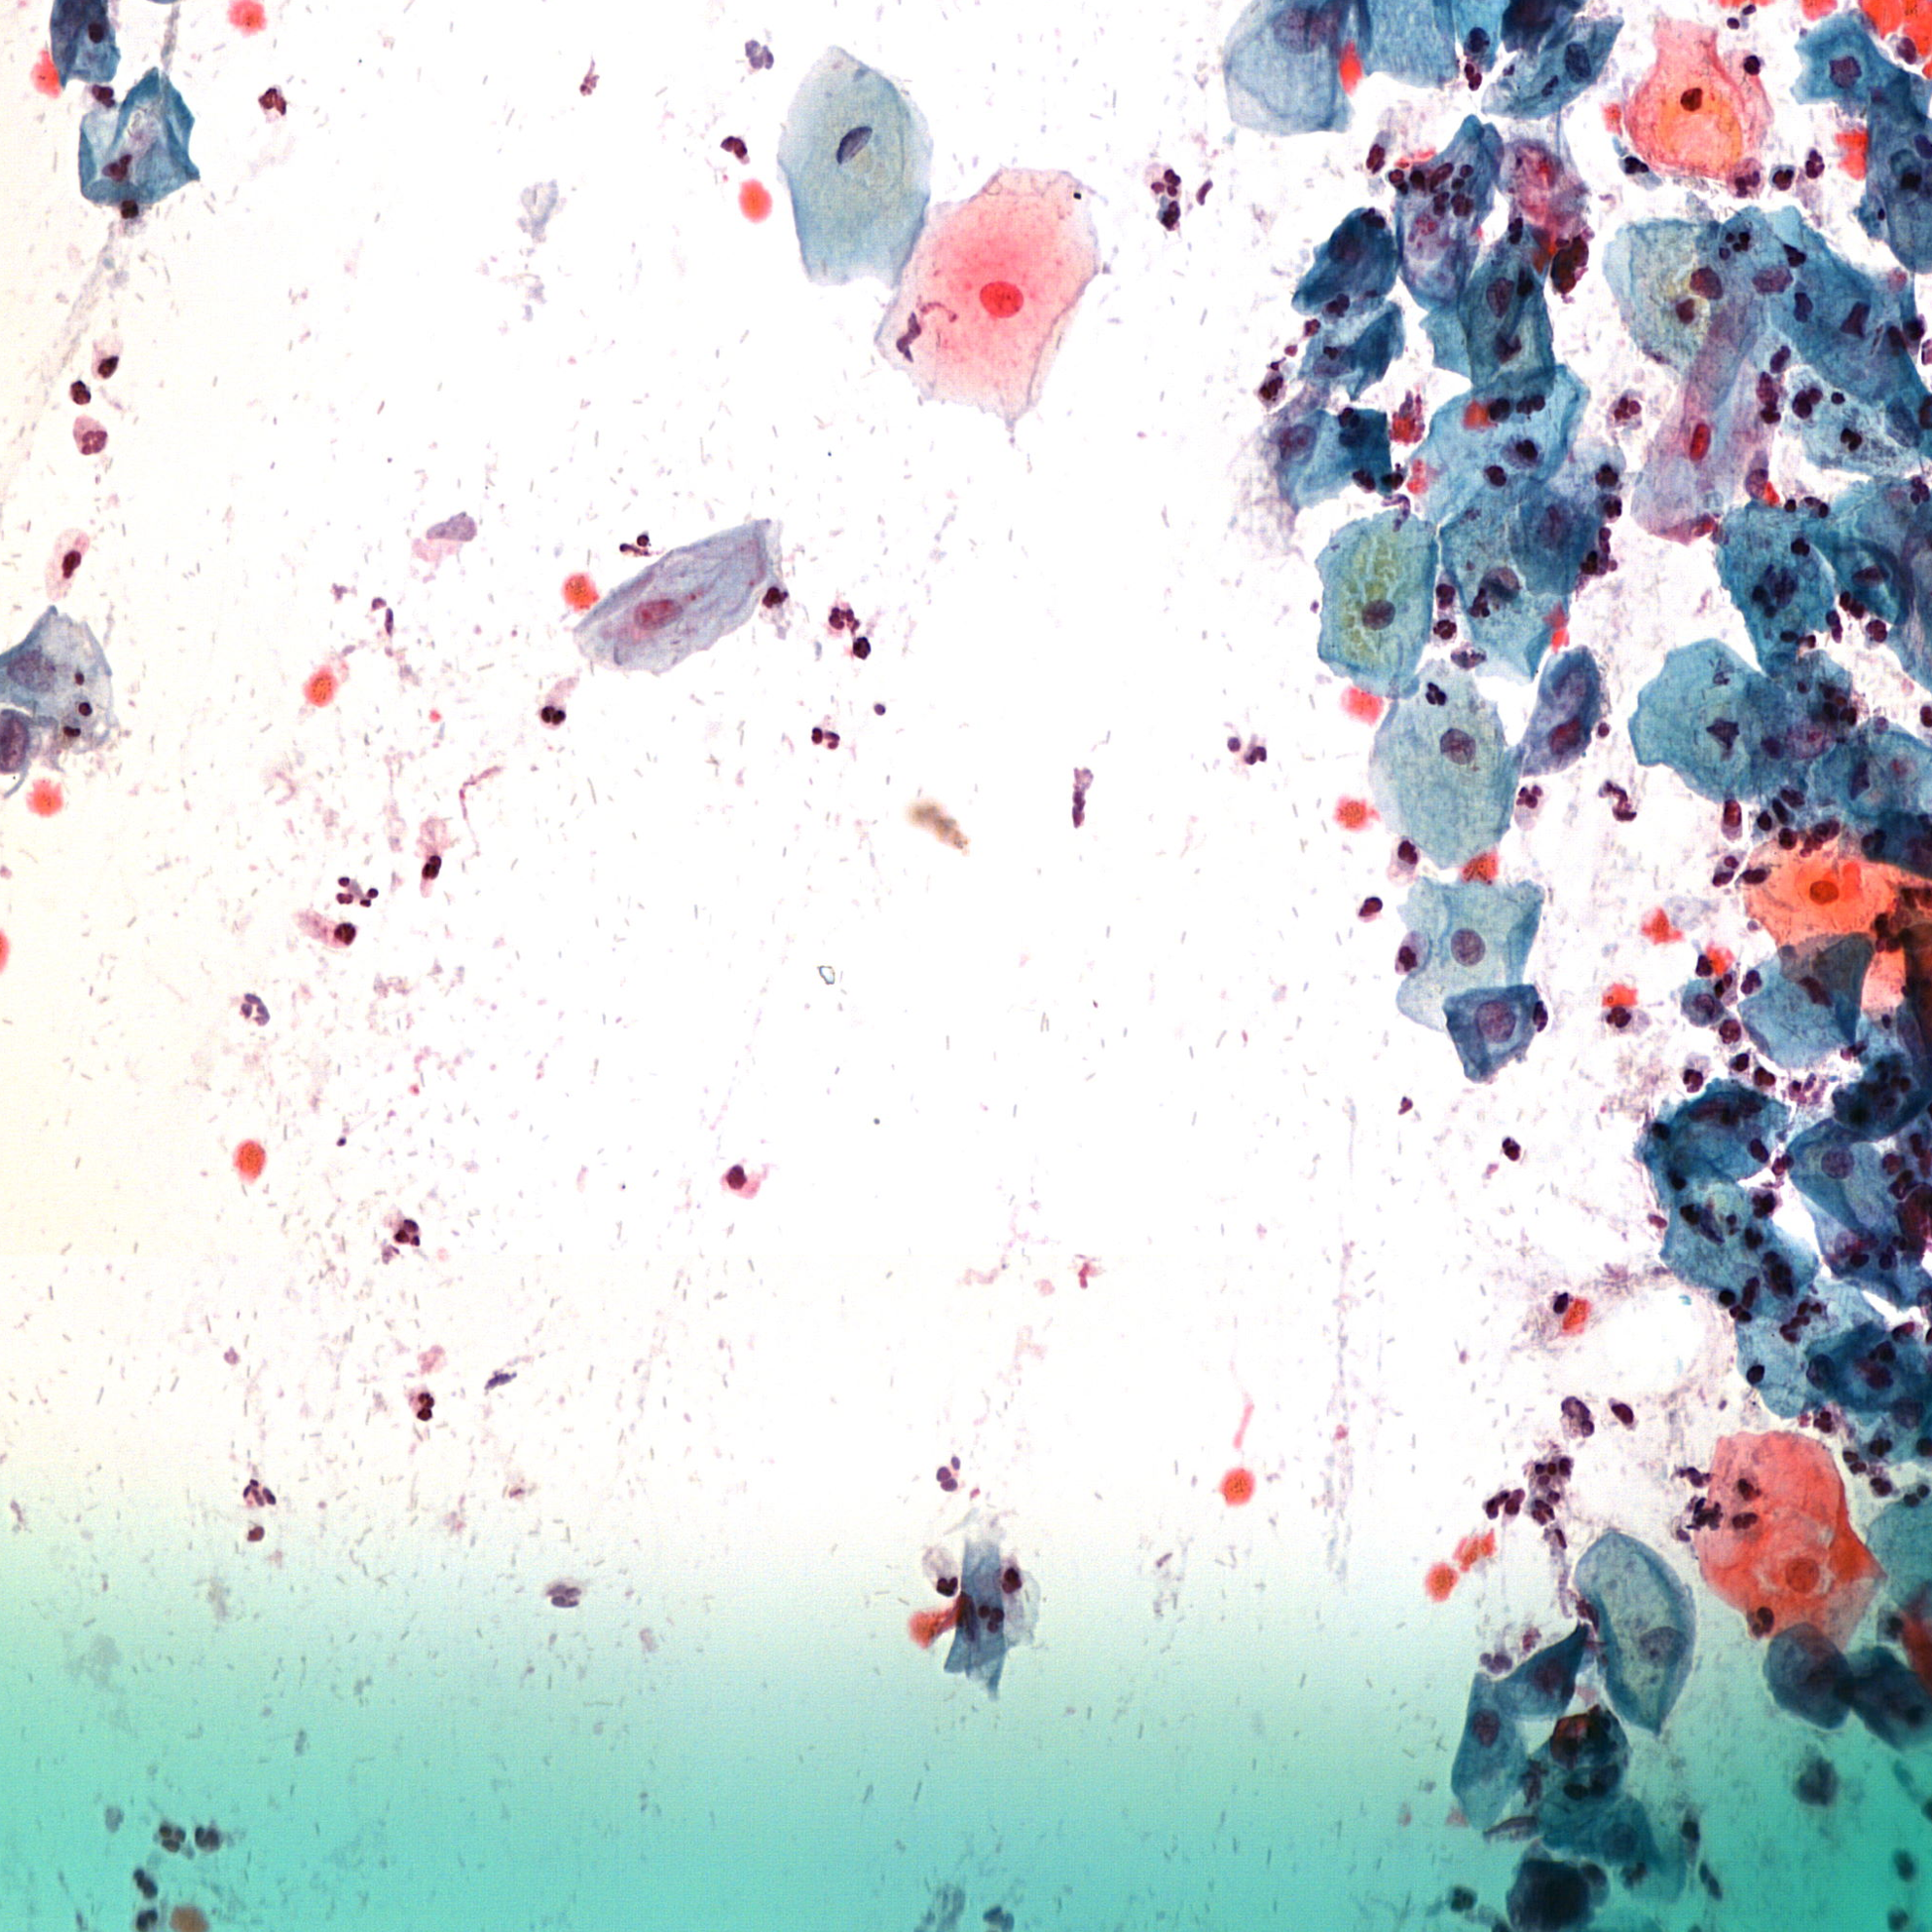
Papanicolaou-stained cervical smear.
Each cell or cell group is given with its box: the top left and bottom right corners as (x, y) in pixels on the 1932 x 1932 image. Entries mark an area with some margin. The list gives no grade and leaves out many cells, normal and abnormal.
Abnormal epithelial cells: (1184, 325), (1474, 589)
Not suitable for evaluation: (0, 0), (284, 302)